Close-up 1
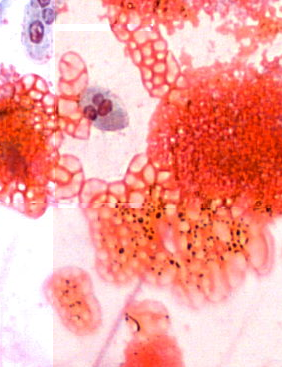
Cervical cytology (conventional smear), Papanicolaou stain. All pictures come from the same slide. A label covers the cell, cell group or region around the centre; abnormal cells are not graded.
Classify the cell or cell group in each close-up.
Not suitable for evaluation.
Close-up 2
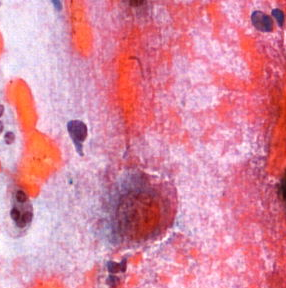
Read as not suitable for evaluation.
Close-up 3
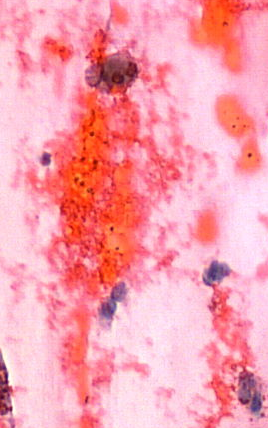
Read as not suitable for evaluation.
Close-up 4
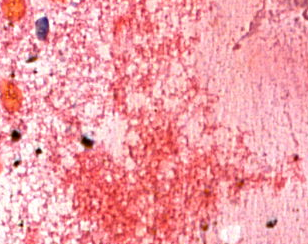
Classified as not suitable for evaluation.
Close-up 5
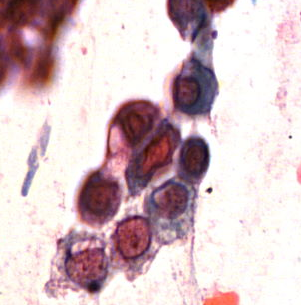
Not suitable for evaluation.